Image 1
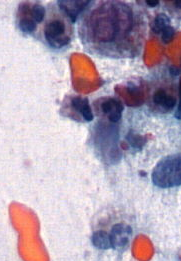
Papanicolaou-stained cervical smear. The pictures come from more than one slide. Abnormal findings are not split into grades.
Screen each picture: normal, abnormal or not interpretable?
Classified as abnormal epithelial cells.
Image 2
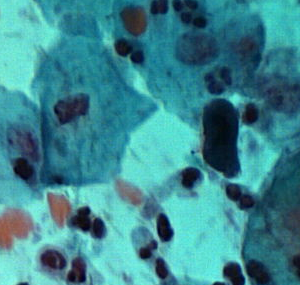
Read as normal, NILM.
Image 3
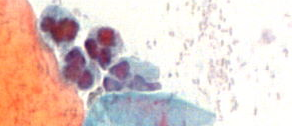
Seen here: unsuitable for assessment.
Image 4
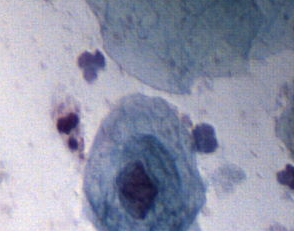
Classified as abnormal epithelial cells.
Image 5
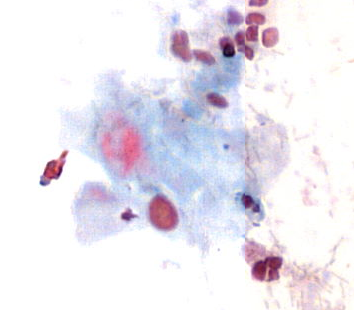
Classified as normal, NILM.
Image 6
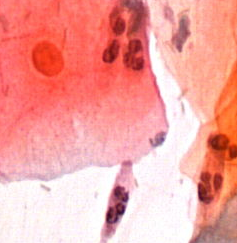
Seen here: normal, NILM.